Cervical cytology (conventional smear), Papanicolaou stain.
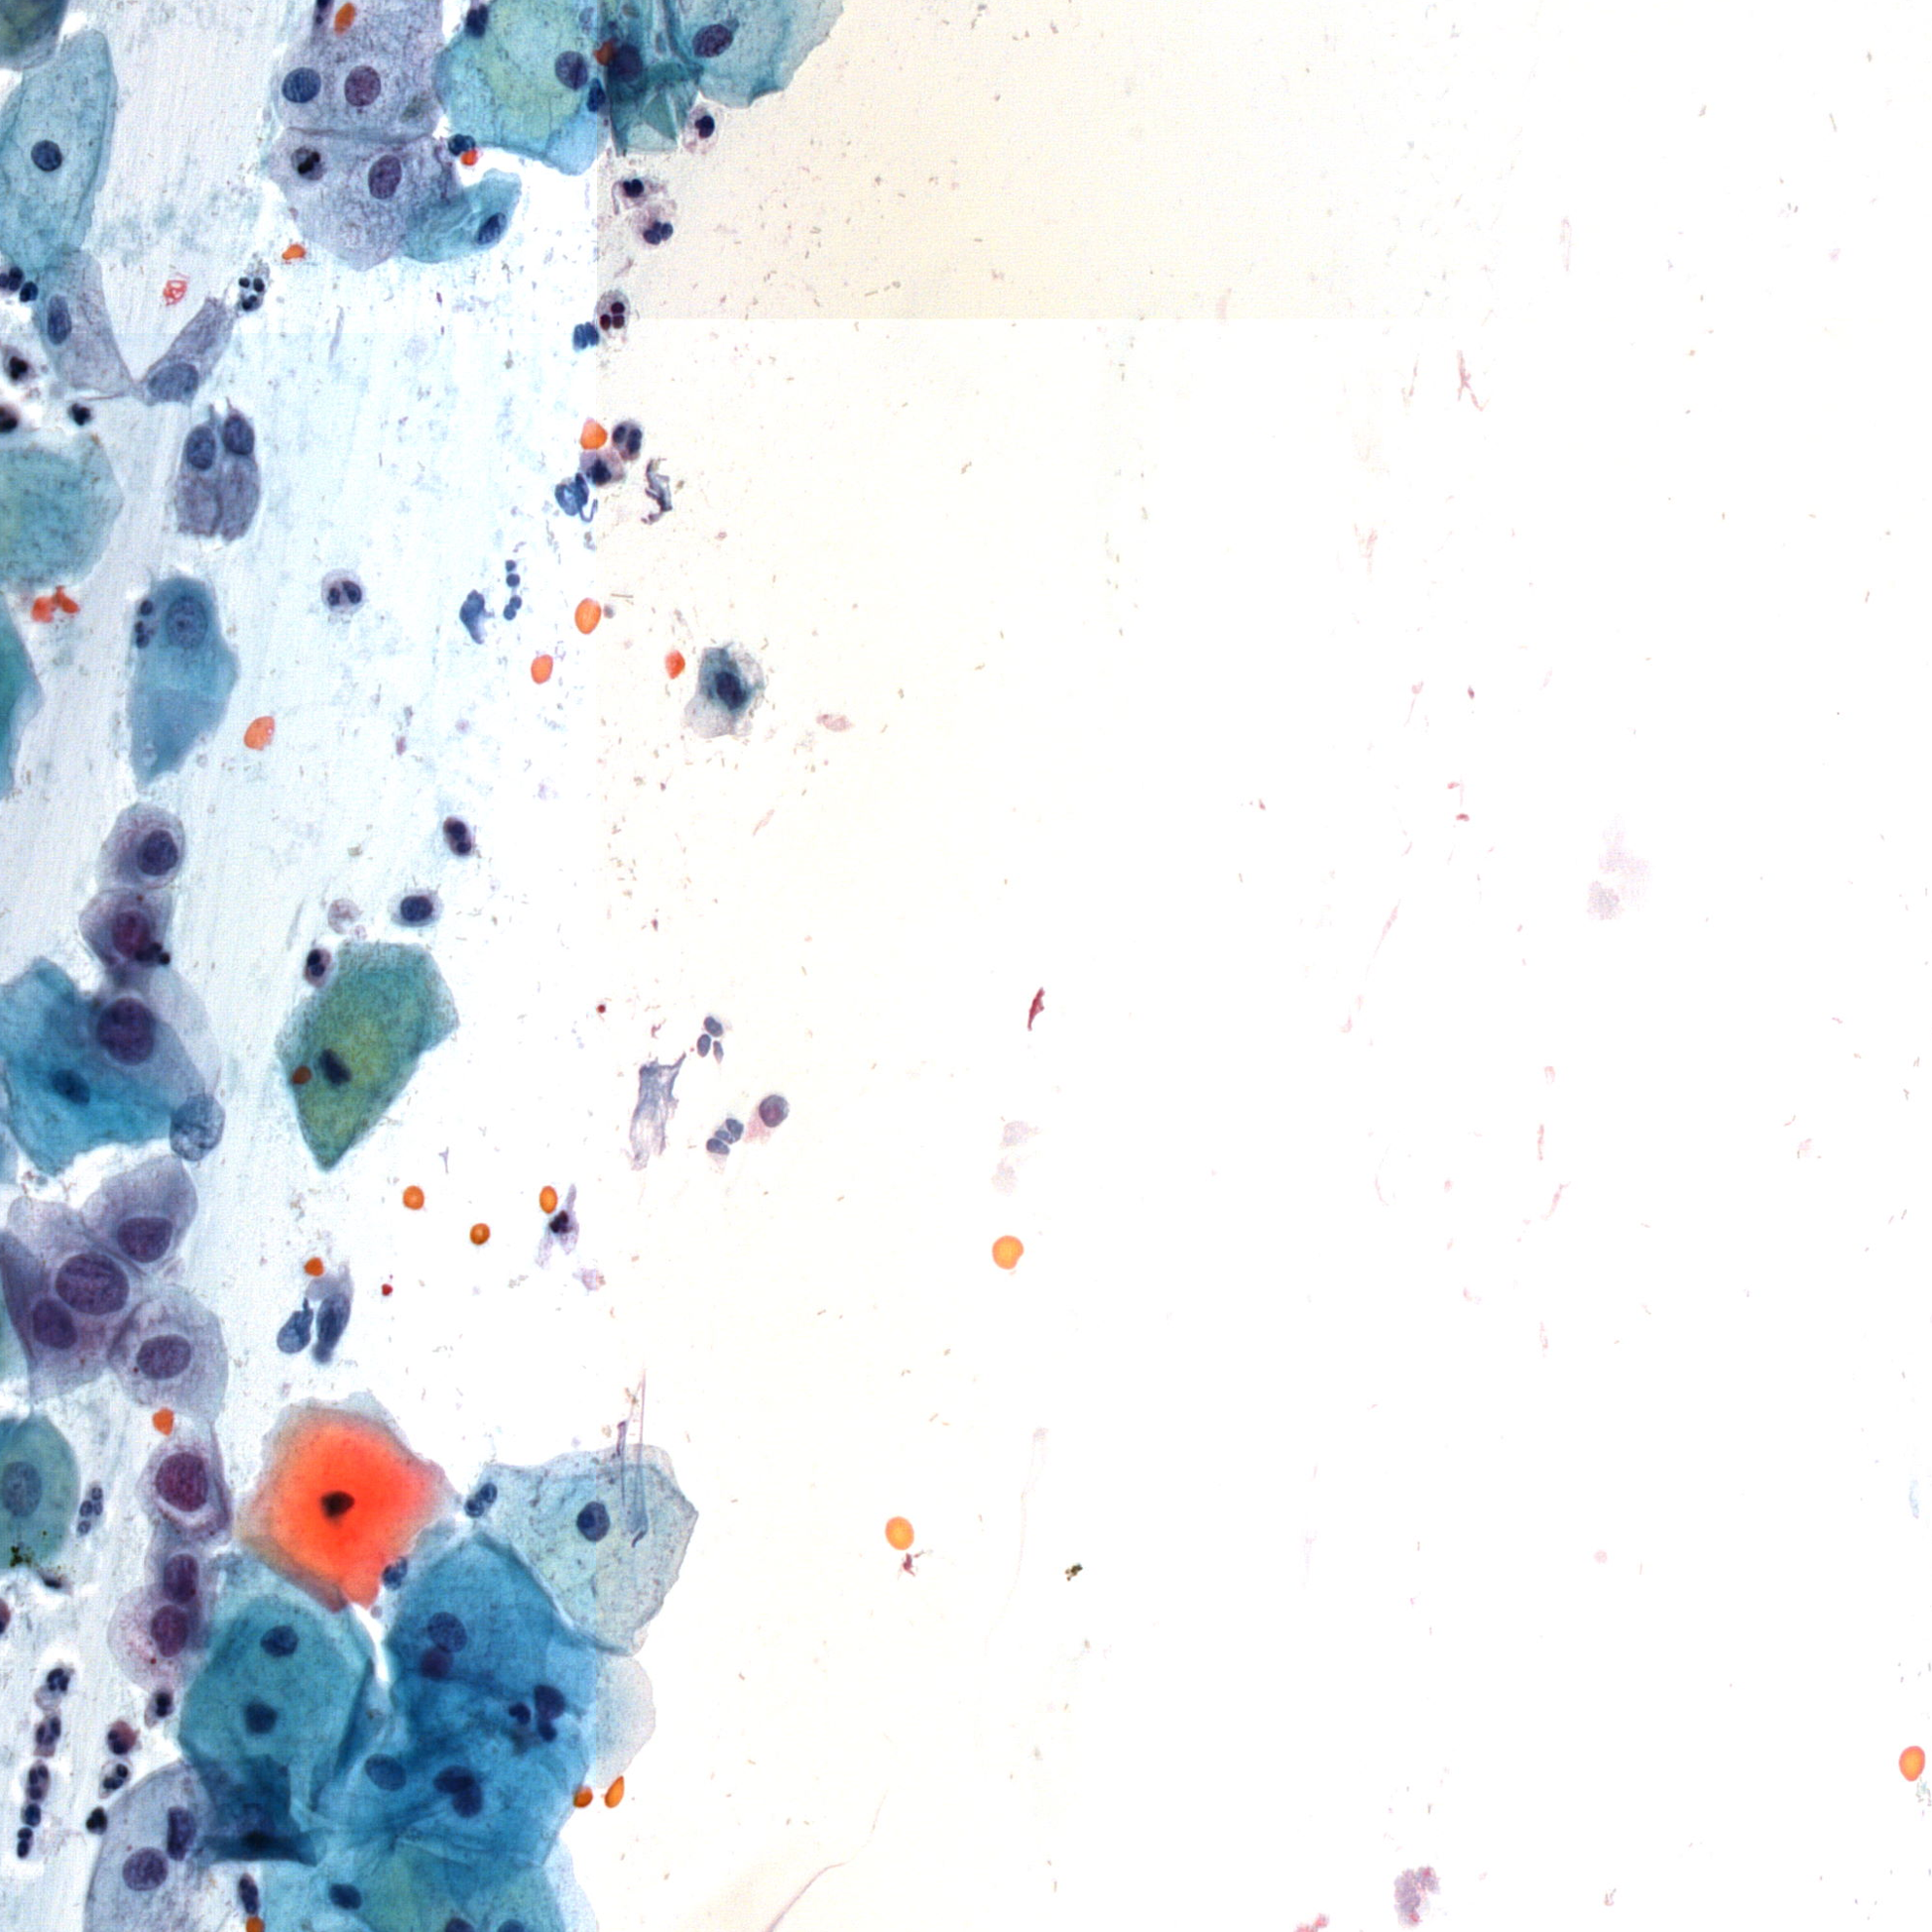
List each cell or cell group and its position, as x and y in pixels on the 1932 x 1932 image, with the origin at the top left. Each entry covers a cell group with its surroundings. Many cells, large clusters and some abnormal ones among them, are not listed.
Normal cells (NILM) at x=53, y=199
Normal cells (NILM) at x=207, y=478
Normal cells (NILM) at x=54, y=515
Normal cells (NILM) at x=179, y=675
Abnormal cells (epithelial cell abnormality) at x=100, y=906
Normal cells (NILM) at x=364, y=1053
Normal cells (NILM) at x=35, y=1492